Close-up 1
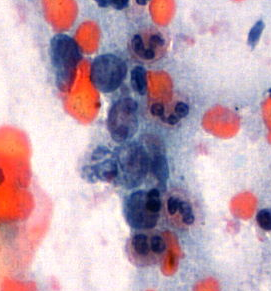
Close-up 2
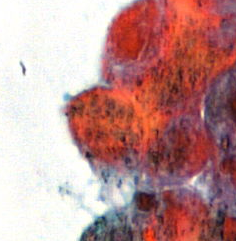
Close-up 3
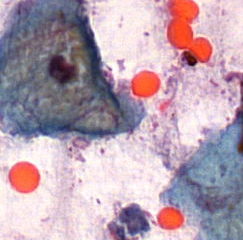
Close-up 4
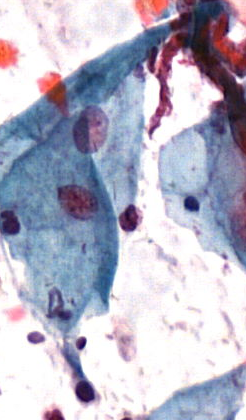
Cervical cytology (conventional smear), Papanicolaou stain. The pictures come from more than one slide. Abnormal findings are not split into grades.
Close-up 1: epithelial cell abnormality
Close-up 2: not interpretable
Close-up 3: negative for intraepithelial lesion or malignancy (NILM)
Close-up 4: negative for intraepithelial lesion or malignancy (NILM)